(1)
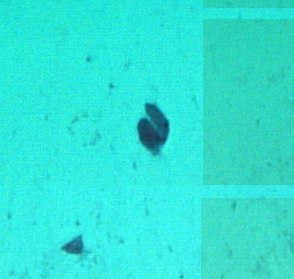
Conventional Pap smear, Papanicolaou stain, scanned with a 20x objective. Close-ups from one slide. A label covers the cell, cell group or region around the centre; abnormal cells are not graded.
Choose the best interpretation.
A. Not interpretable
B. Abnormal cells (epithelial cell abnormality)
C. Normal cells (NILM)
A. Not interpretable
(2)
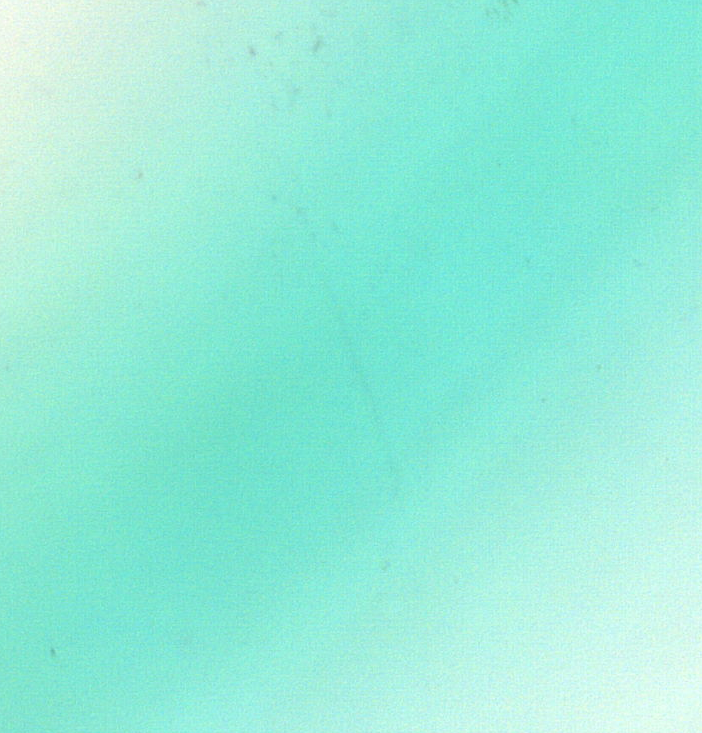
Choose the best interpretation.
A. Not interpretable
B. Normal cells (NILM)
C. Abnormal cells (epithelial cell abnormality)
A. Not interpretable
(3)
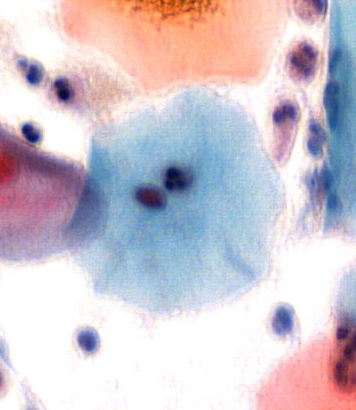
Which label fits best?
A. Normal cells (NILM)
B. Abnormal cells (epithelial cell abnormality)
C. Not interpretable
A. Normal cells (NILM)